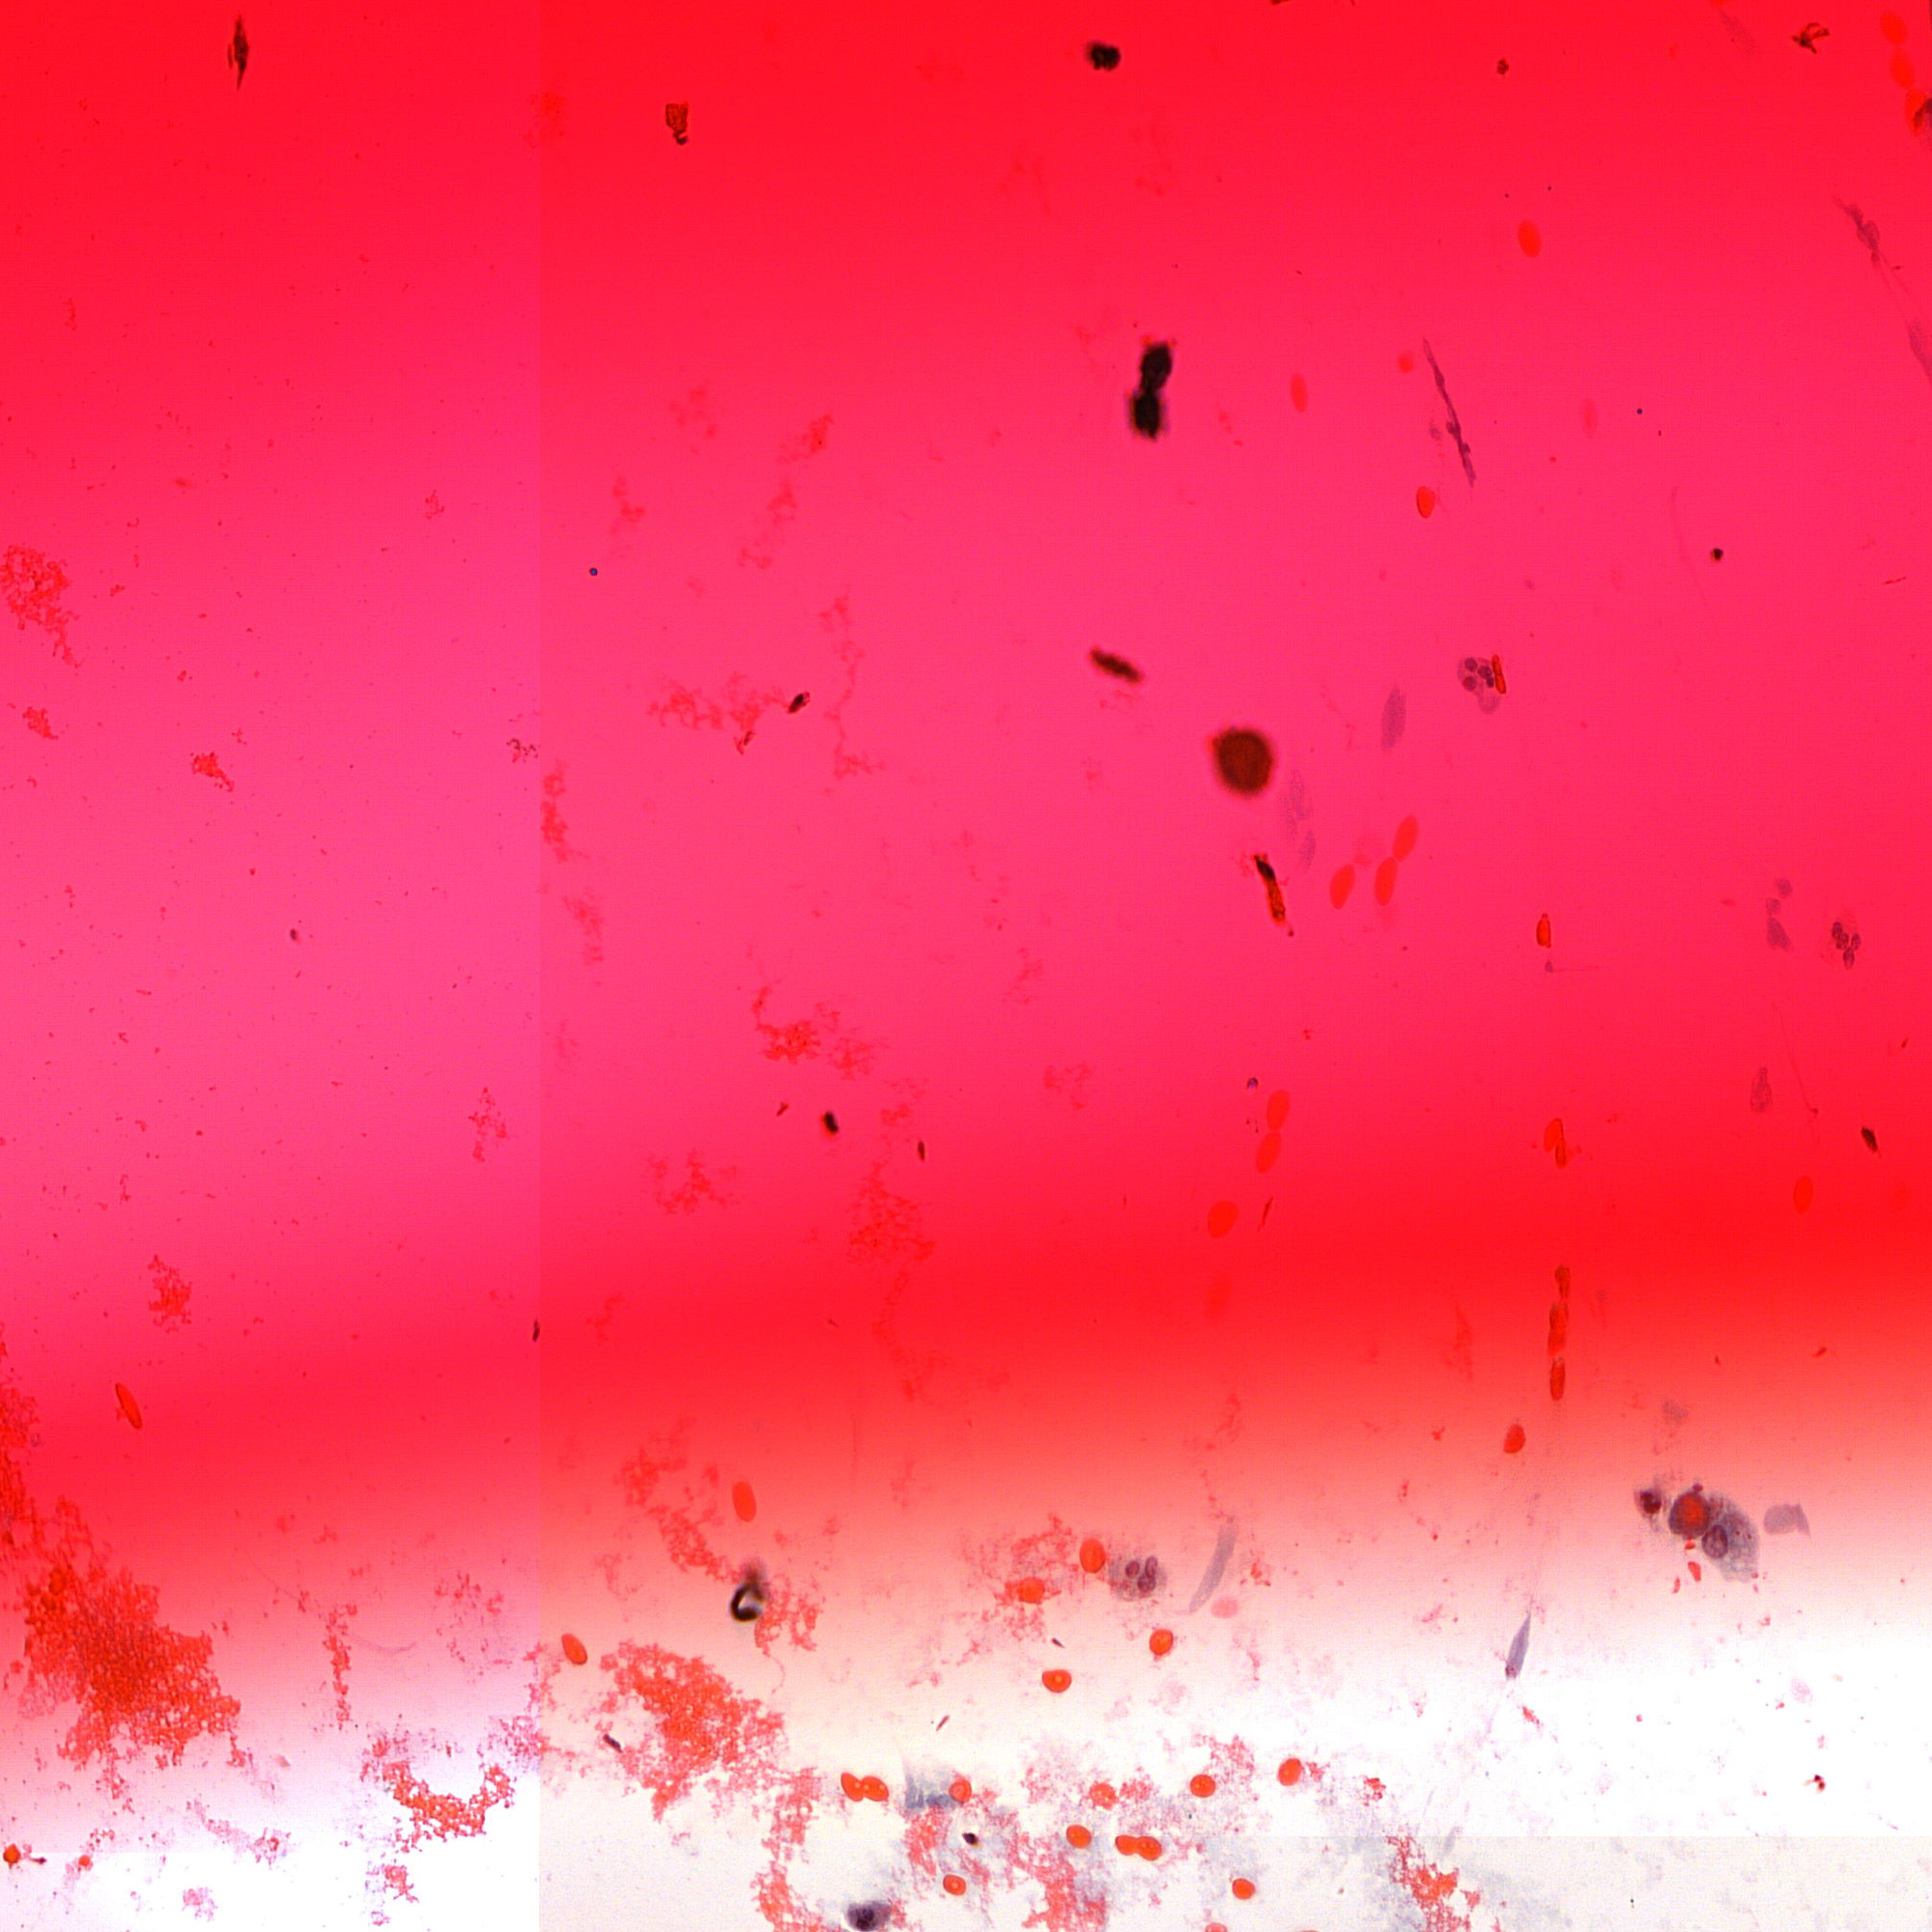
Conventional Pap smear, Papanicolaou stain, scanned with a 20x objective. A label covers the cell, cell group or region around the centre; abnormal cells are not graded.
Seen here: not interpretable.